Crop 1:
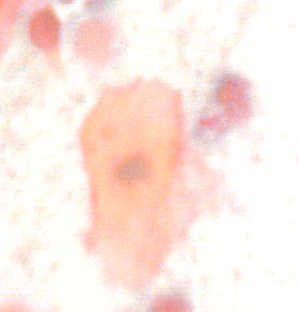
Conventional Pap smear, Papanicolaou stain, scanned with a 20x objective.
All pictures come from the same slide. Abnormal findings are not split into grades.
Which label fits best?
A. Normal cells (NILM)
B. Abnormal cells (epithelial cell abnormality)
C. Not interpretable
C. Not interpretable
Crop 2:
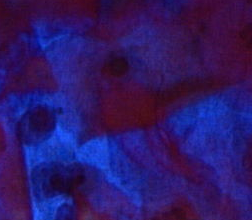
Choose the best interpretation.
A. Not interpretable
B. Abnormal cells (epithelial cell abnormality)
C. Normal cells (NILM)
A. Not interpretable